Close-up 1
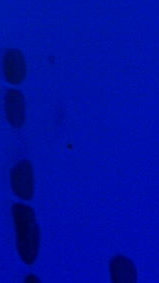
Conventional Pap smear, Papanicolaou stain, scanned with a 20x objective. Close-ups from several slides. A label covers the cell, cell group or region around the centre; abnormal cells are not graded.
Unsuitable for assessment.
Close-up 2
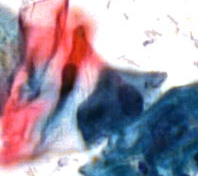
Classified as unsuitable for assessment.
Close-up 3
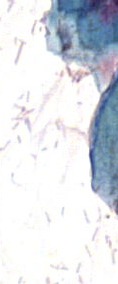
Seen here: unsuitable for assessment.